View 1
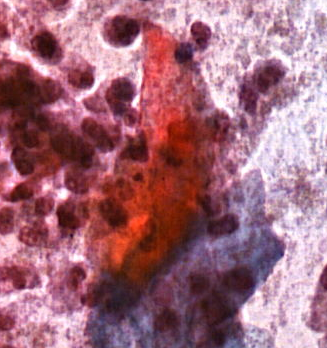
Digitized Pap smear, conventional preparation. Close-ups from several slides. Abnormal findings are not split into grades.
Screening result: unsuitable for assessment
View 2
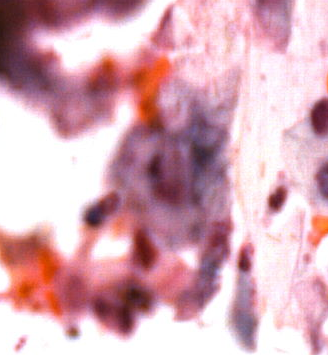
Screening result: unsuitable for assessment
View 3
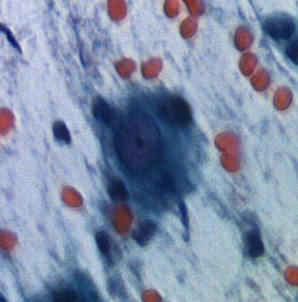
Screening result: unsuitable for assessment
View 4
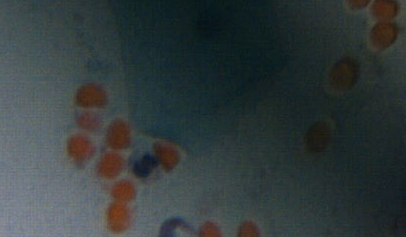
Screening result: unsuitable for assessment
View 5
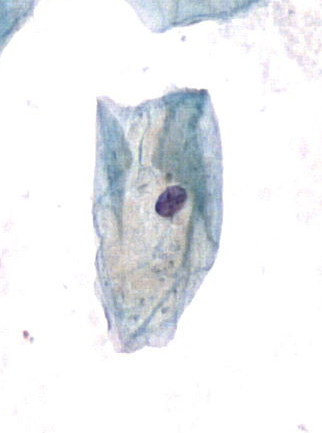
Screening result: negative for intraepithelial lesion or malignancy (NILM)
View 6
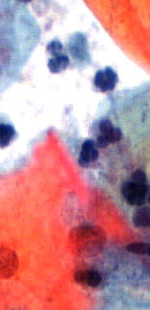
Screening result: negative for intraepithelial lesion or malignancy (NILM)
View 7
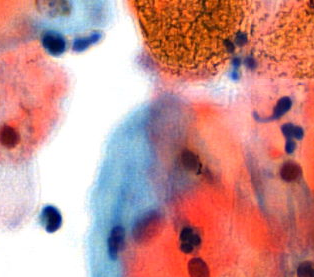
Screening result: unsuitable for assessment
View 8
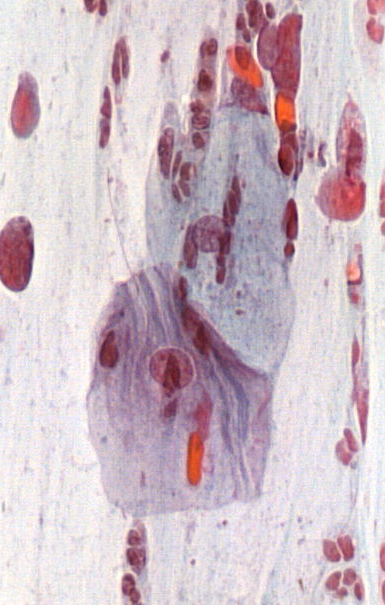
Screening result: negative for intraepithelial lesion or malignancy (NILM)